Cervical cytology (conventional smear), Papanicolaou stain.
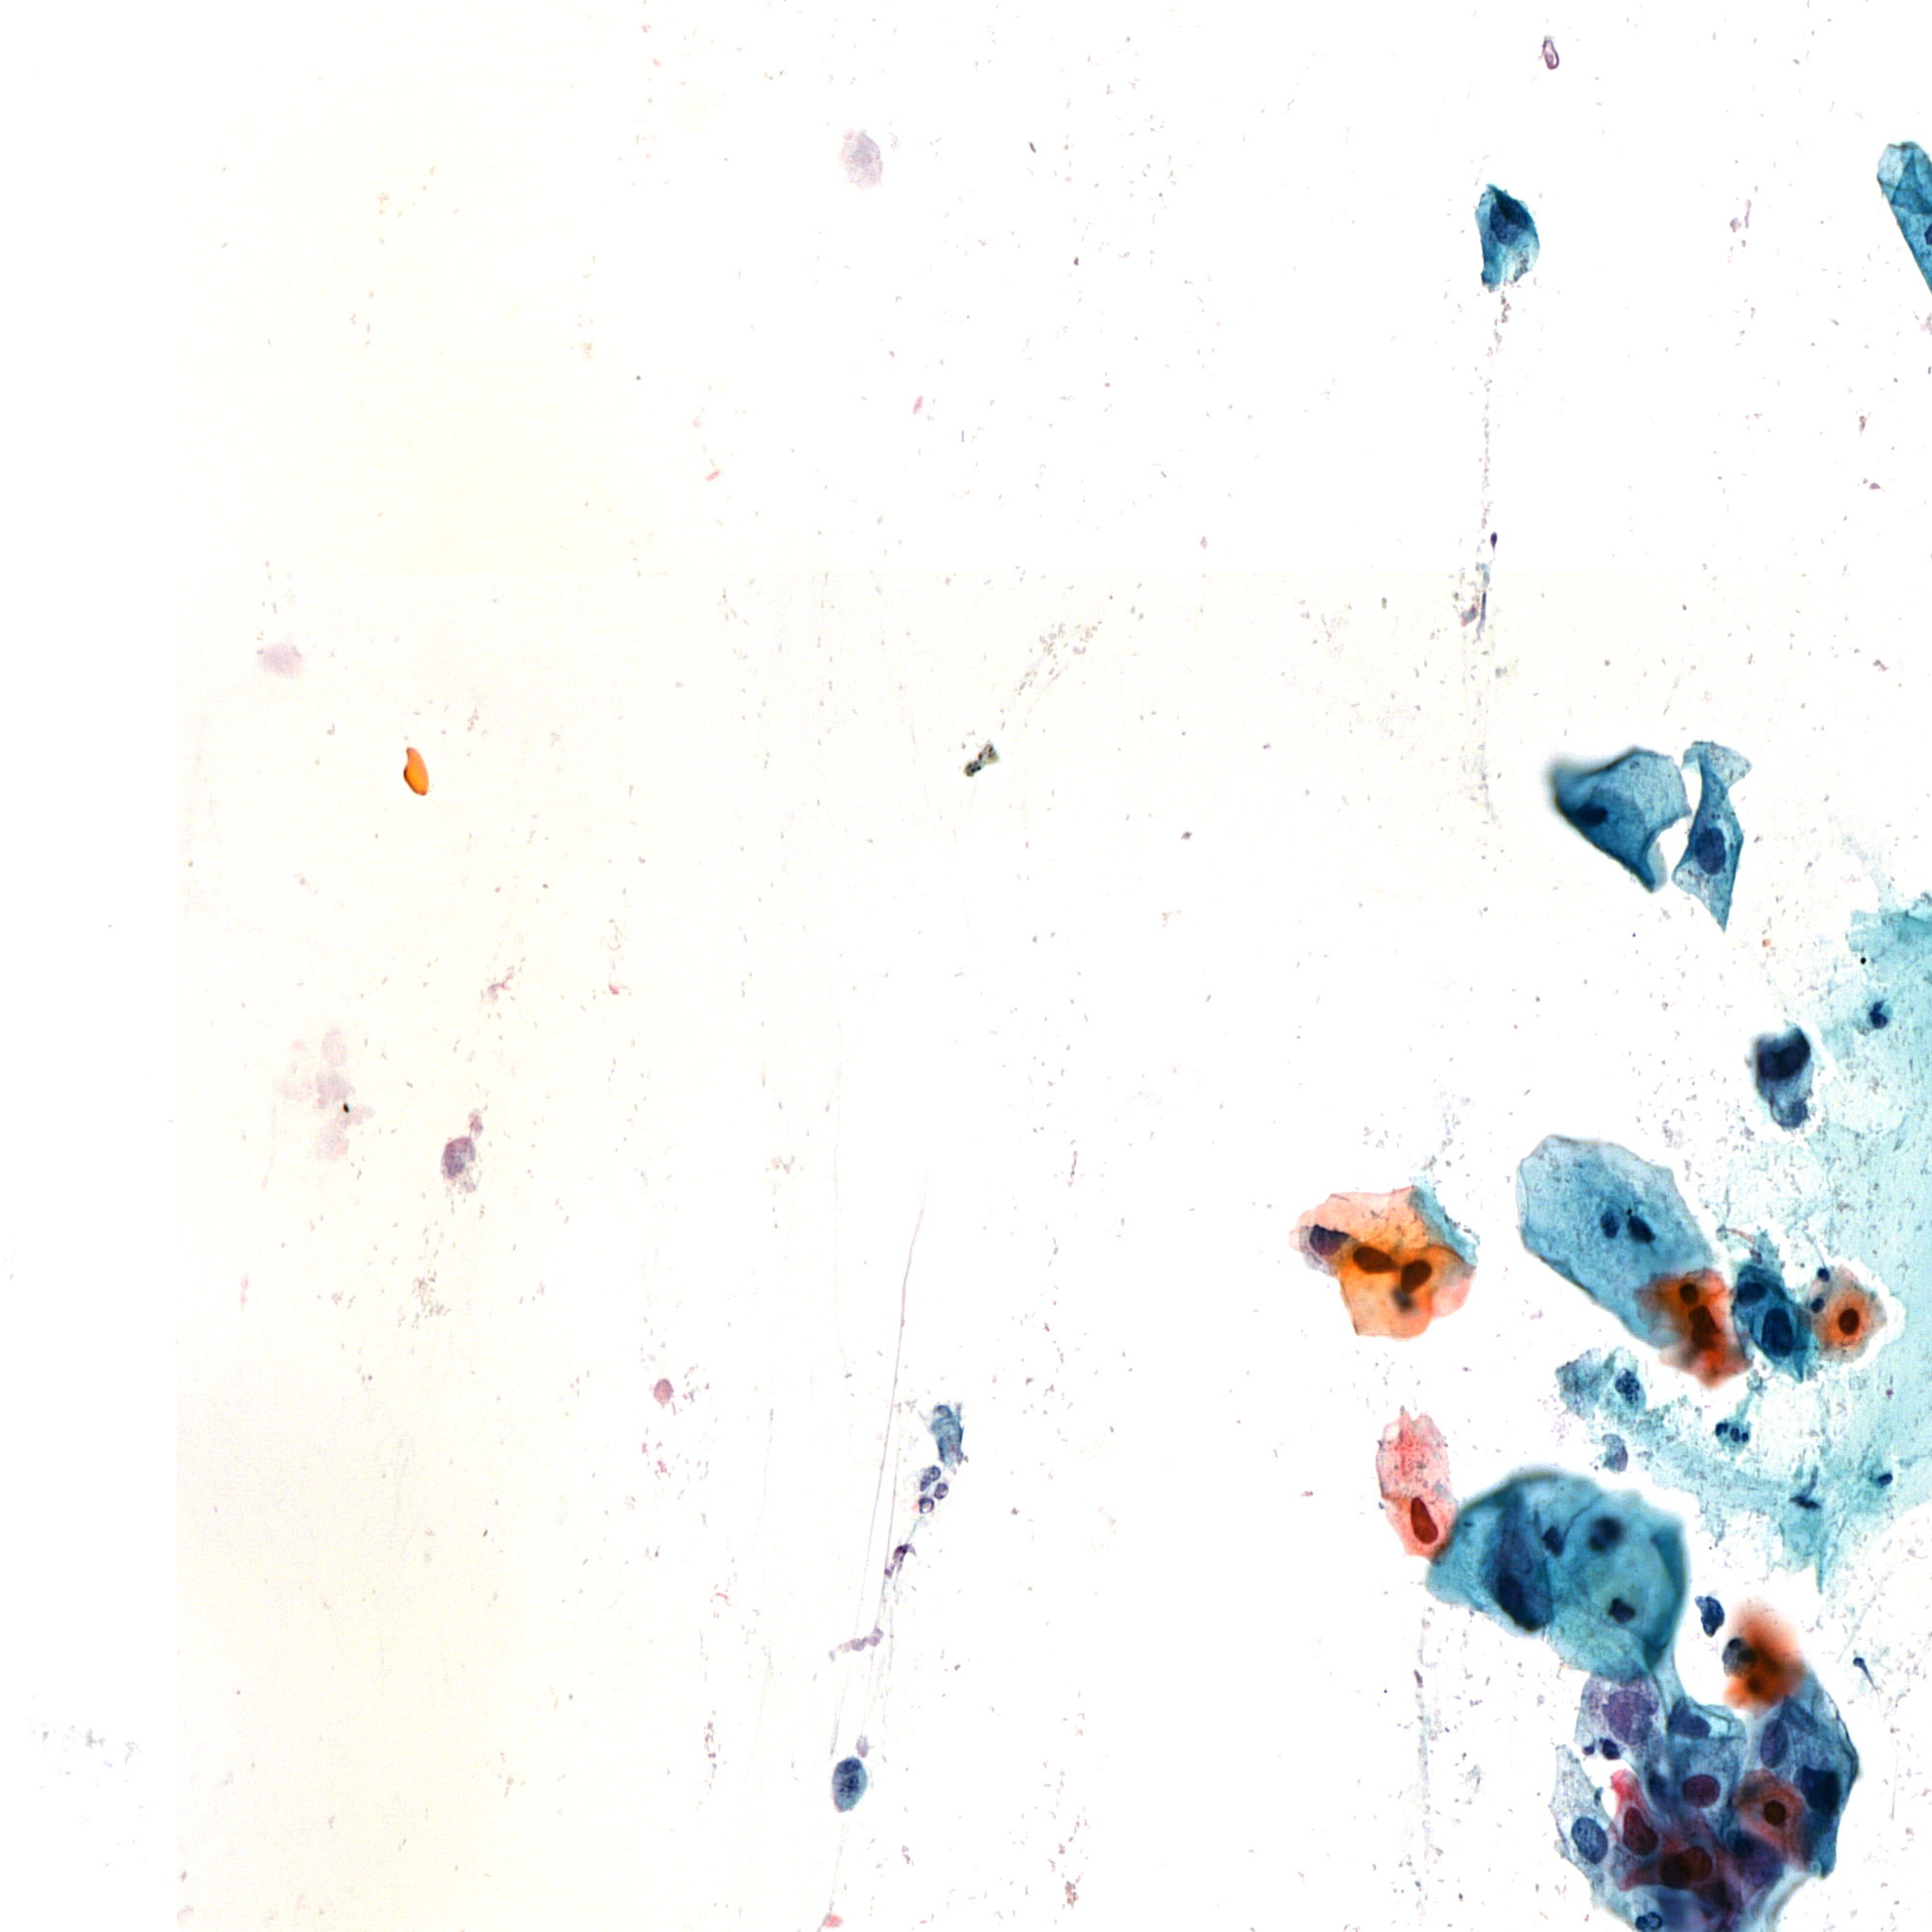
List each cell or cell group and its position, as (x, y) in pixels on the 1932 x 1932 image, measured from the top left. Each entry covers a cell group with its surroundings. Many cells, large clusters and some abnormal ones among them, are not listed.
- (1510, 241): epithelial cell abnormality
- (1617, 807): epithelial cell abnormality
- (1896, 1241): epithelial cell abnormality
- (1633, 1249): epithelial cell abnormality
- (1389, 1264): normal cells (NILM)